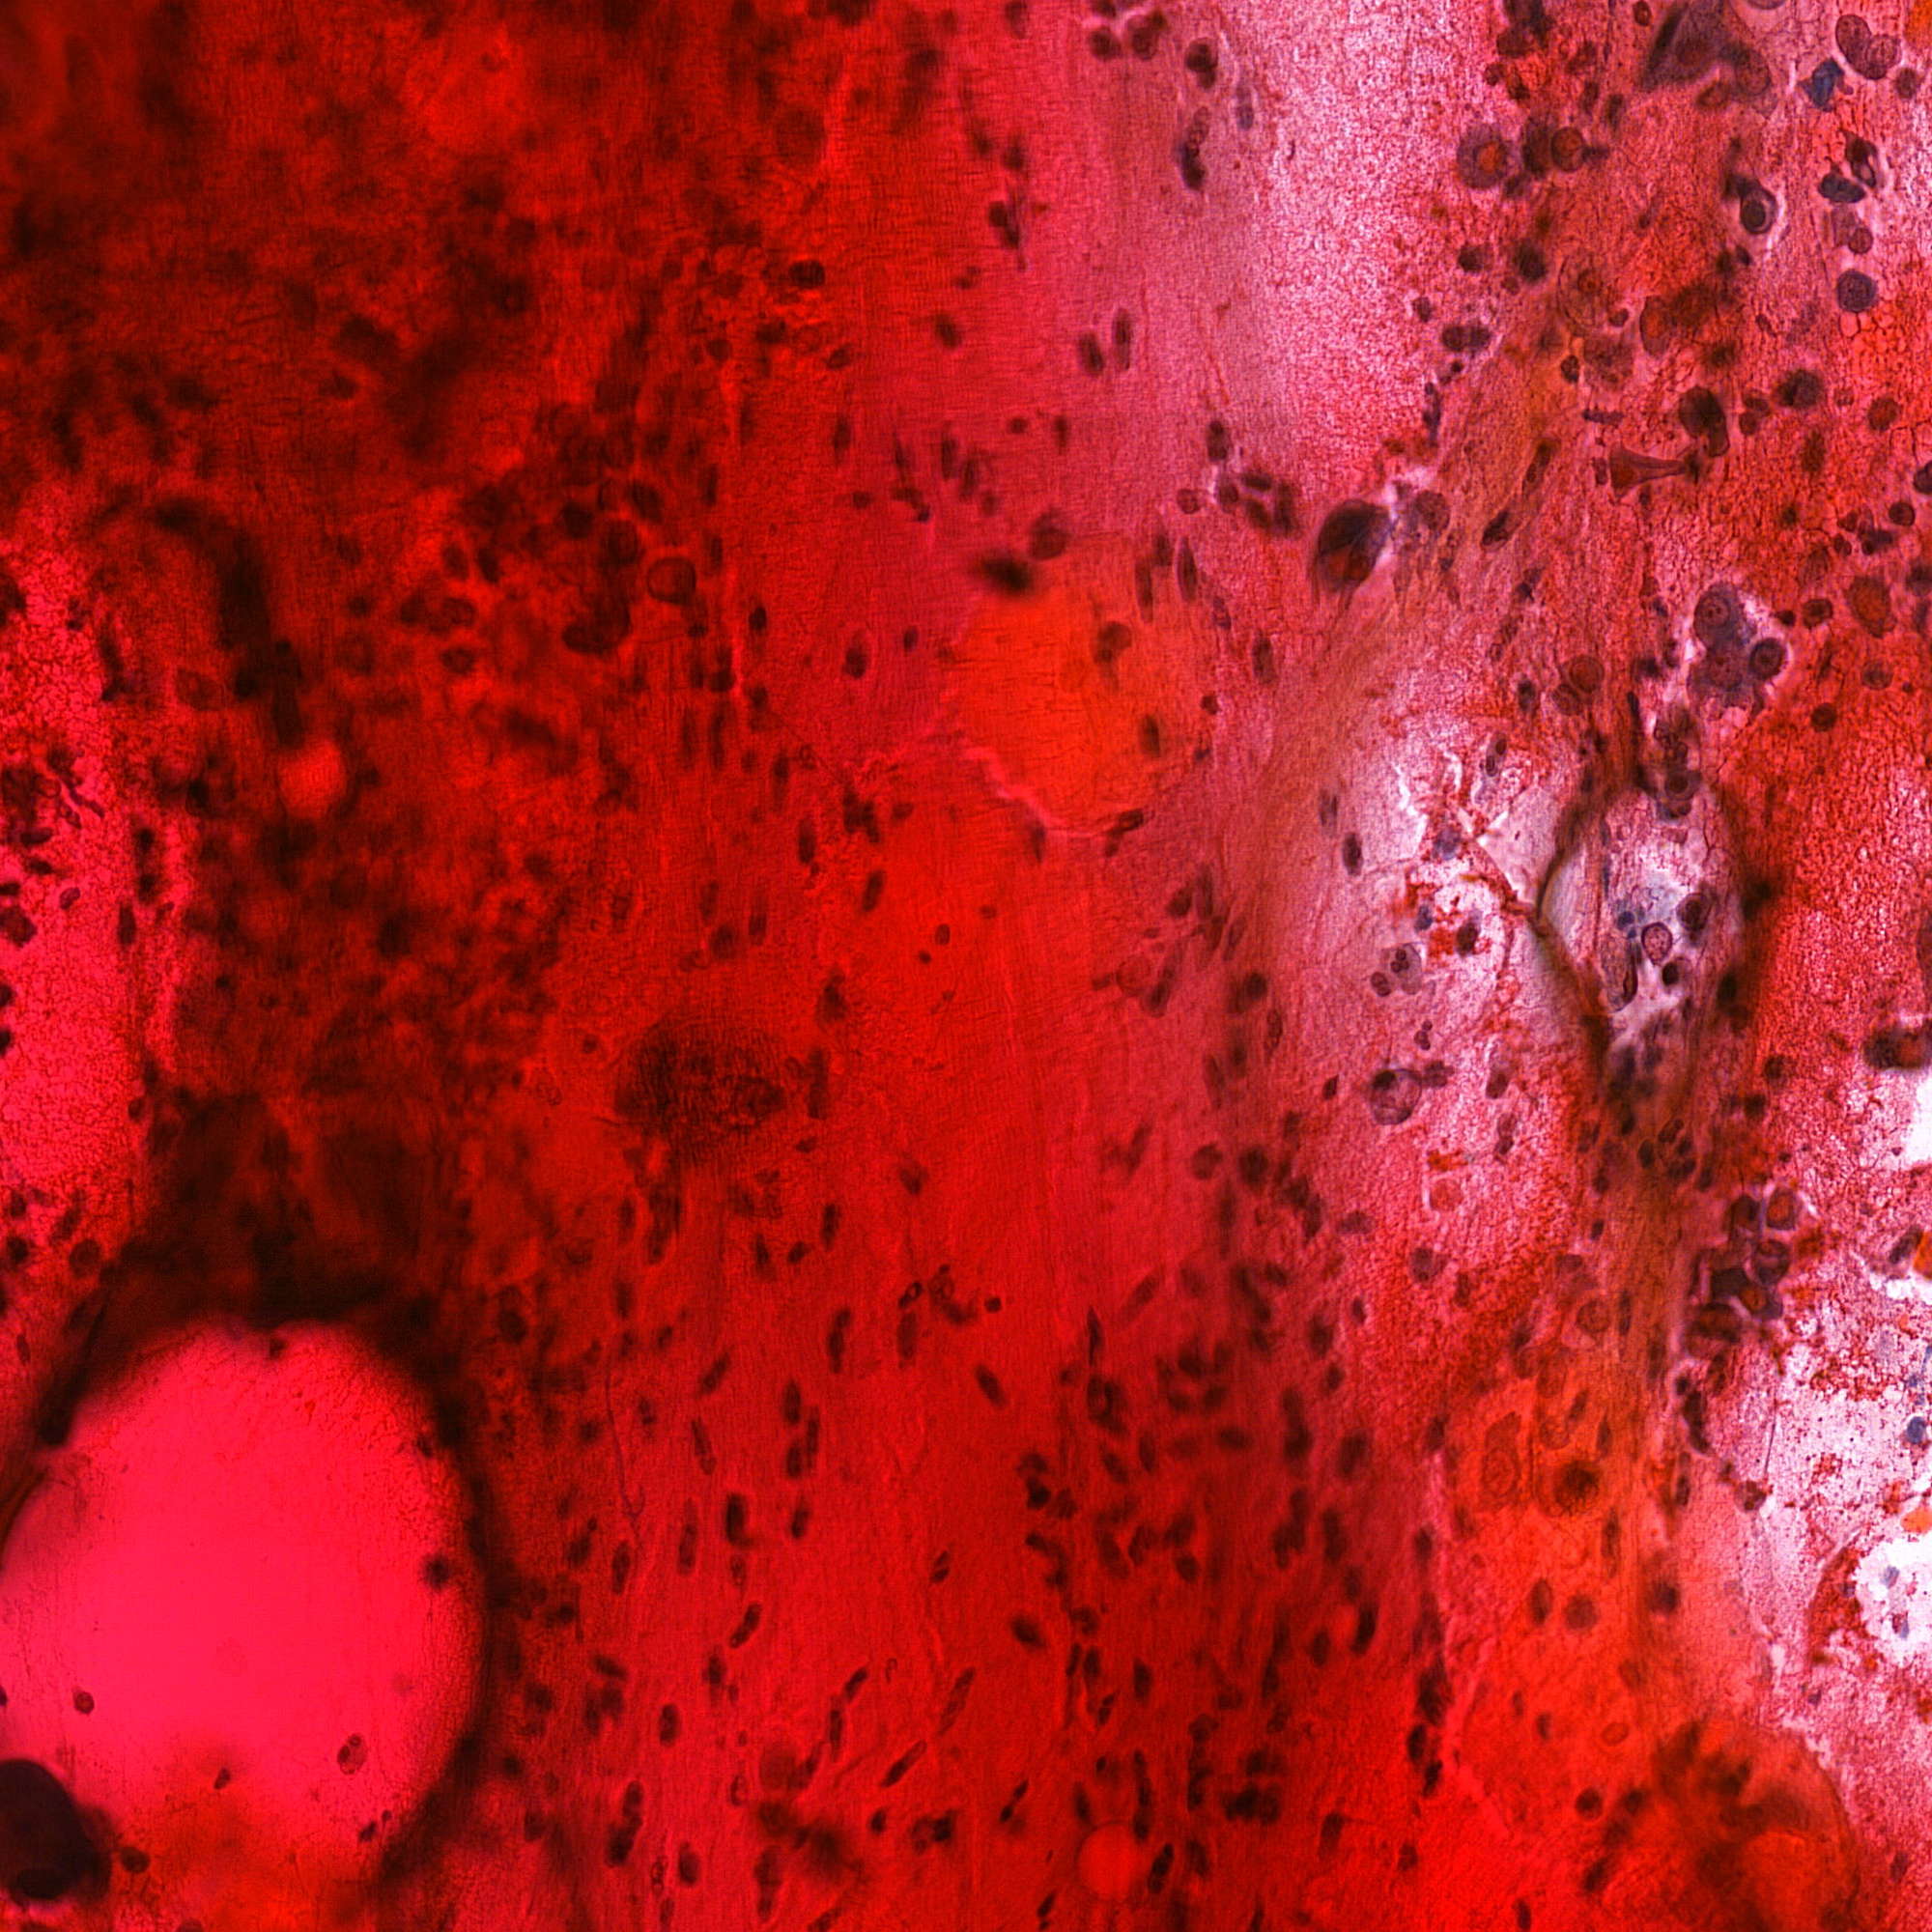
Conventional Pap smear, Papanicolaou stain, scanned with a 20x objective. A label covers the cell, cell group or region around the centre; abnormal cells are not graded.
{"screening_result": "not interpretable"}